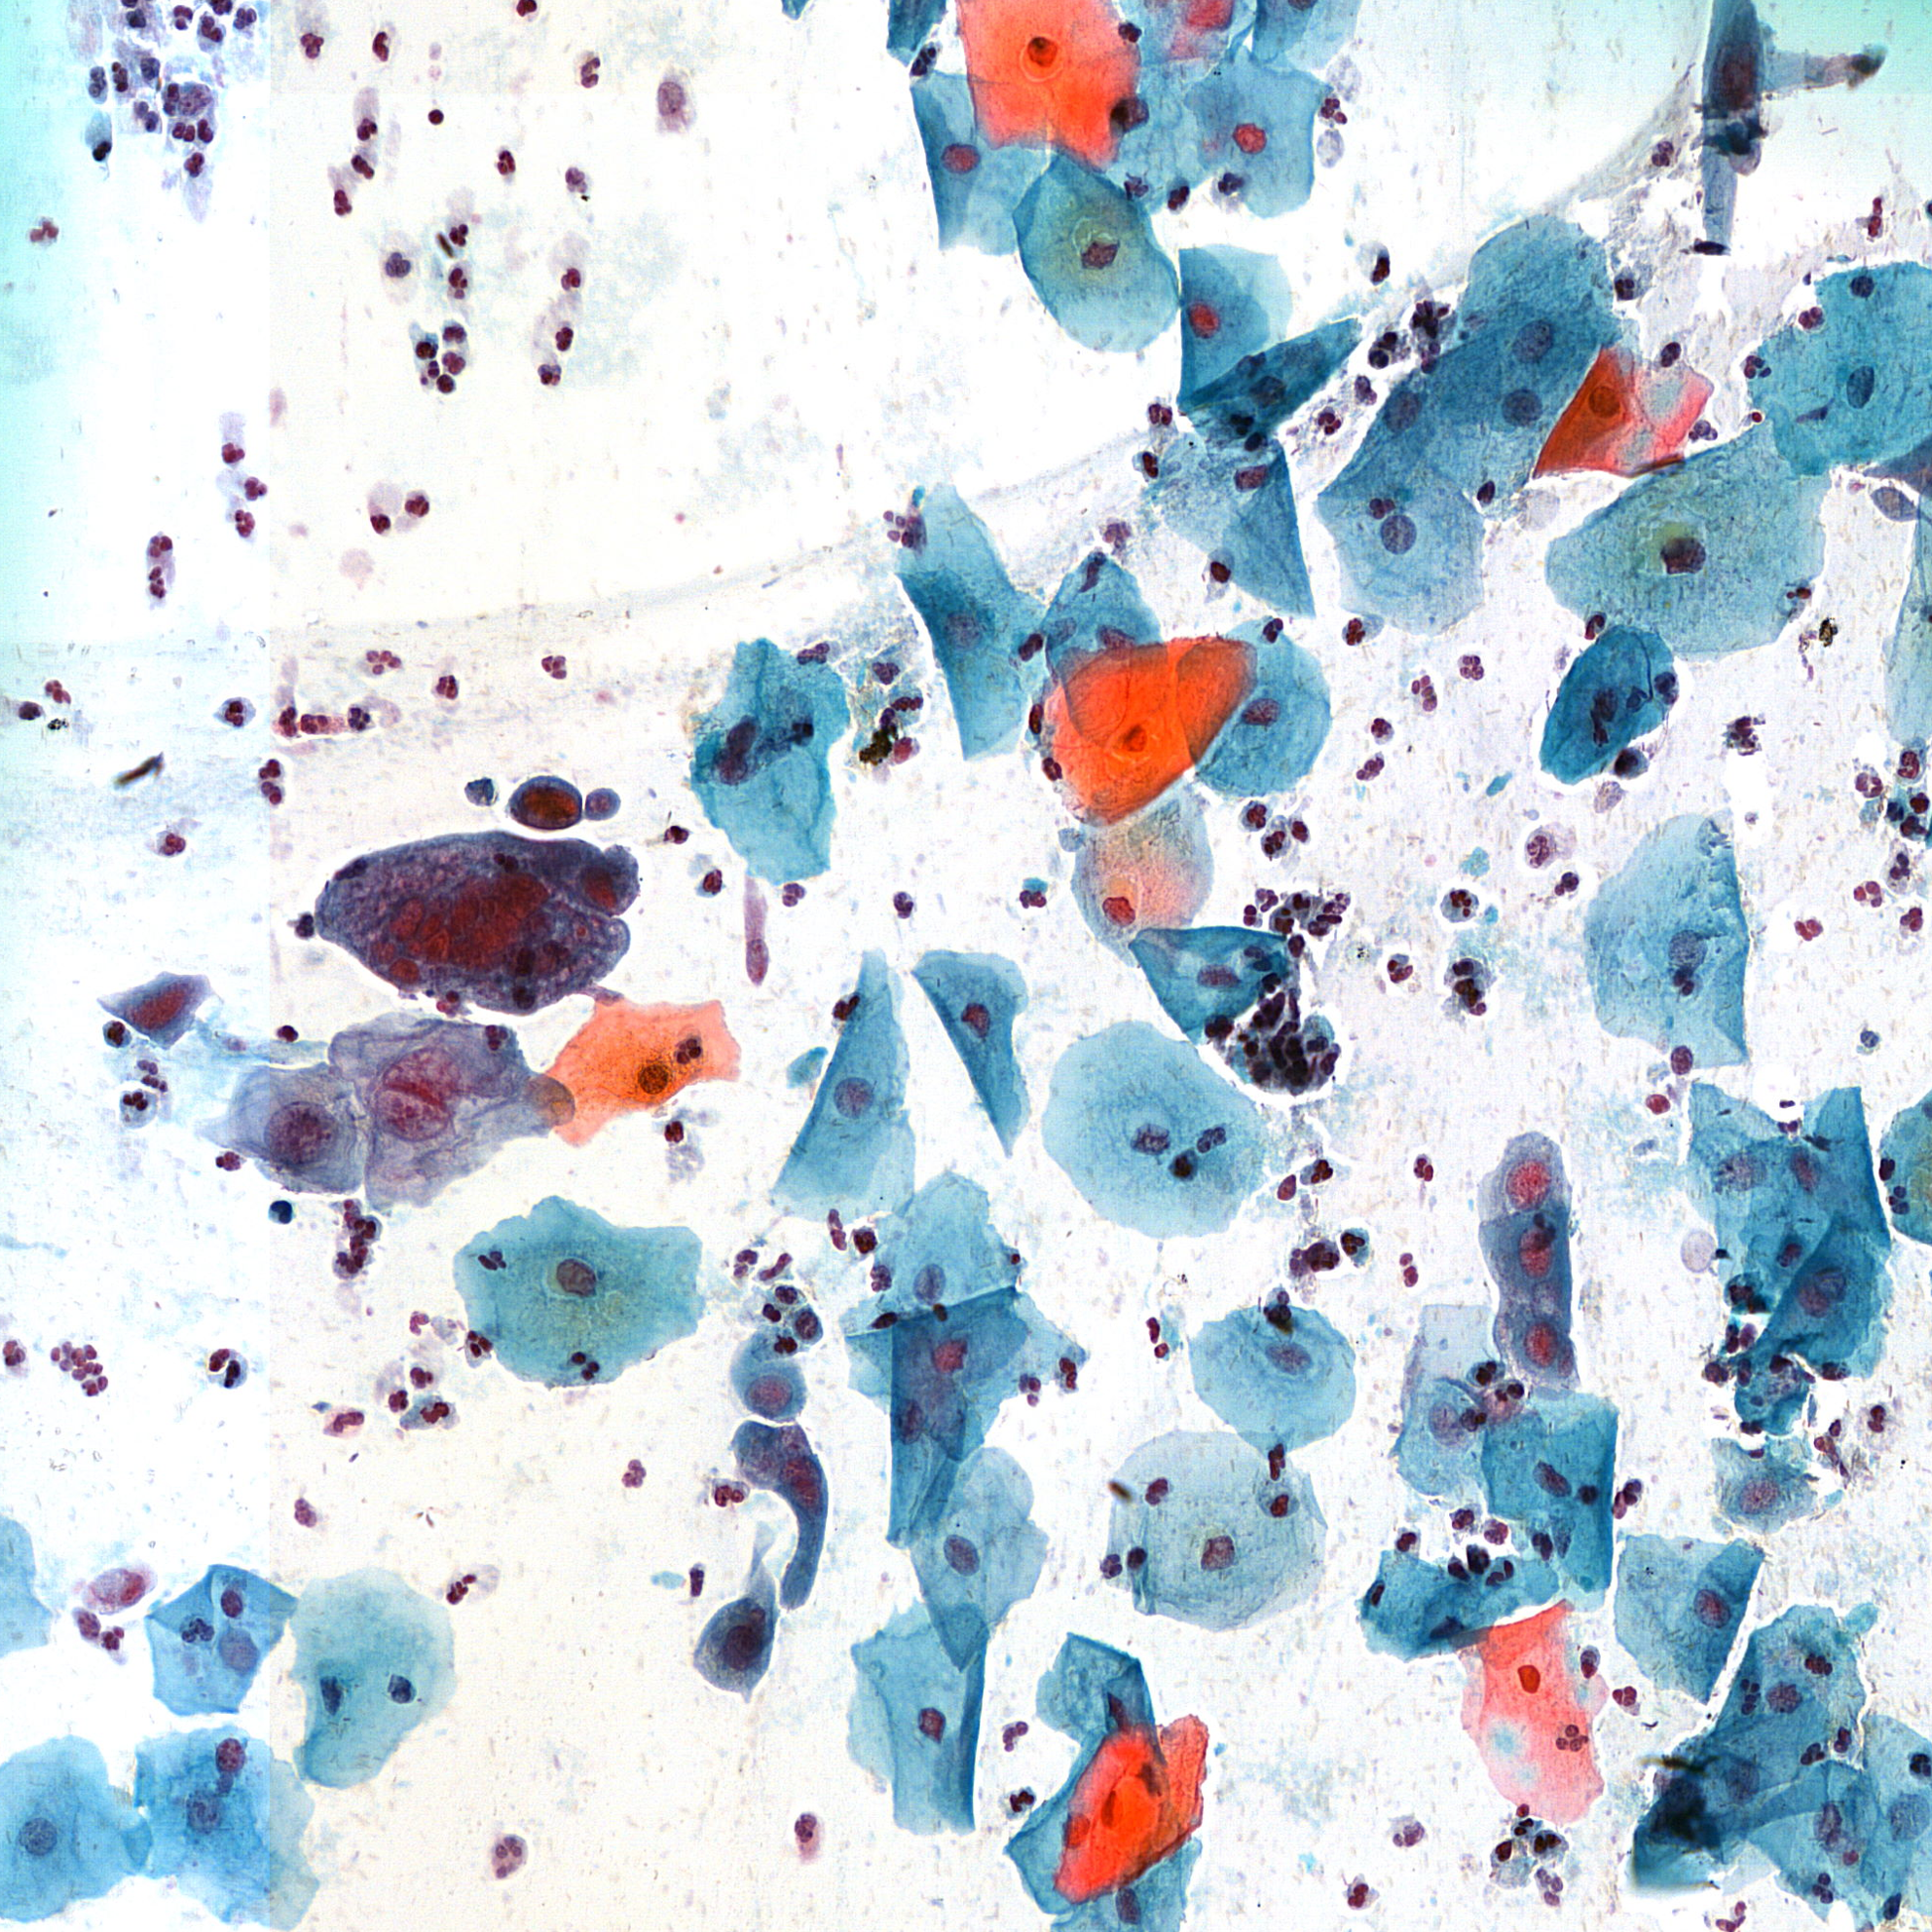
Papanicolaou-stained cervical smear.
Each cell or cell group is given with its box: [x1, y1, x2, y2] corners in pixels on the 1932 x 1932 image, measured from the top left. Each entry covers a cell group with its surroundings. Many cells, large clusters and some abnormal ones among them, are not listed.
- [600, 548, 938, 985]: normal cells (NILM)
- [339, 751, 708, 1060]: epithelial cell abnormality
- [1493, 720, 1843, 1151]: normal cells (NILM)
- [830, 861, 1365, 1332]: normal cells (NILM)